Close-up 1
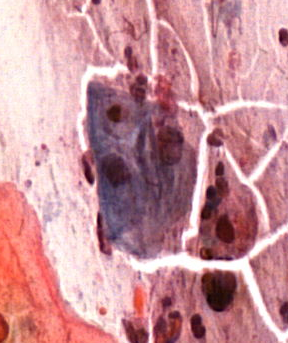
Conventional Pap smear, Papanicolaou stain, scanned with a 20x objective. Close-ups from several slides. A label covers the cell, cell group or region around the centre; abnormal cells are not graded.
Interpretation: not suitable for evaluation.
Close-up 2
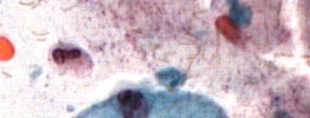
Not suitable for evaluation.
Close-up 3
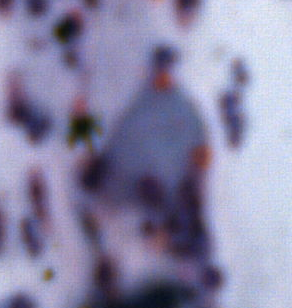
Seen here: not suitable for evaluation.
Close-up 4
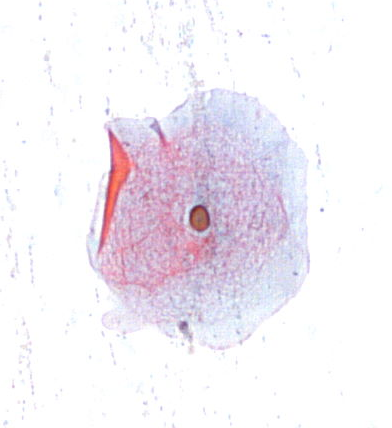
Interpretation: normal, NILM.
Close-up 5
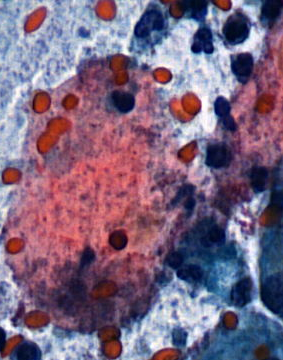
Interpretation: normal, NILM.
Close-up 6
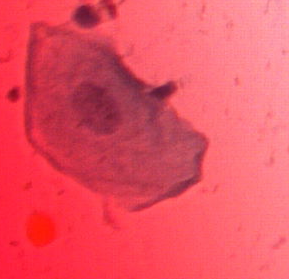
Seen here: epithelial cell abnormality.
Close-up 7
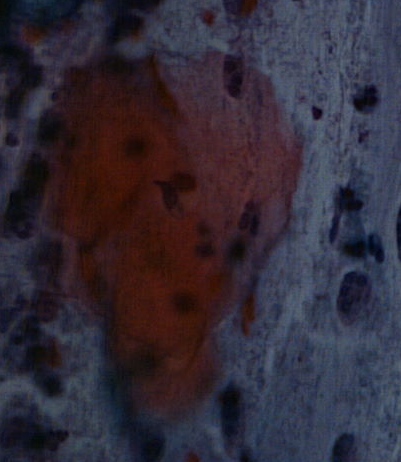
Seen here: not suitable for evaluation.
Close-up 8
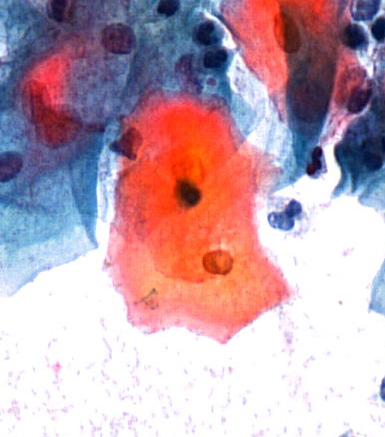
Normal, NILM.